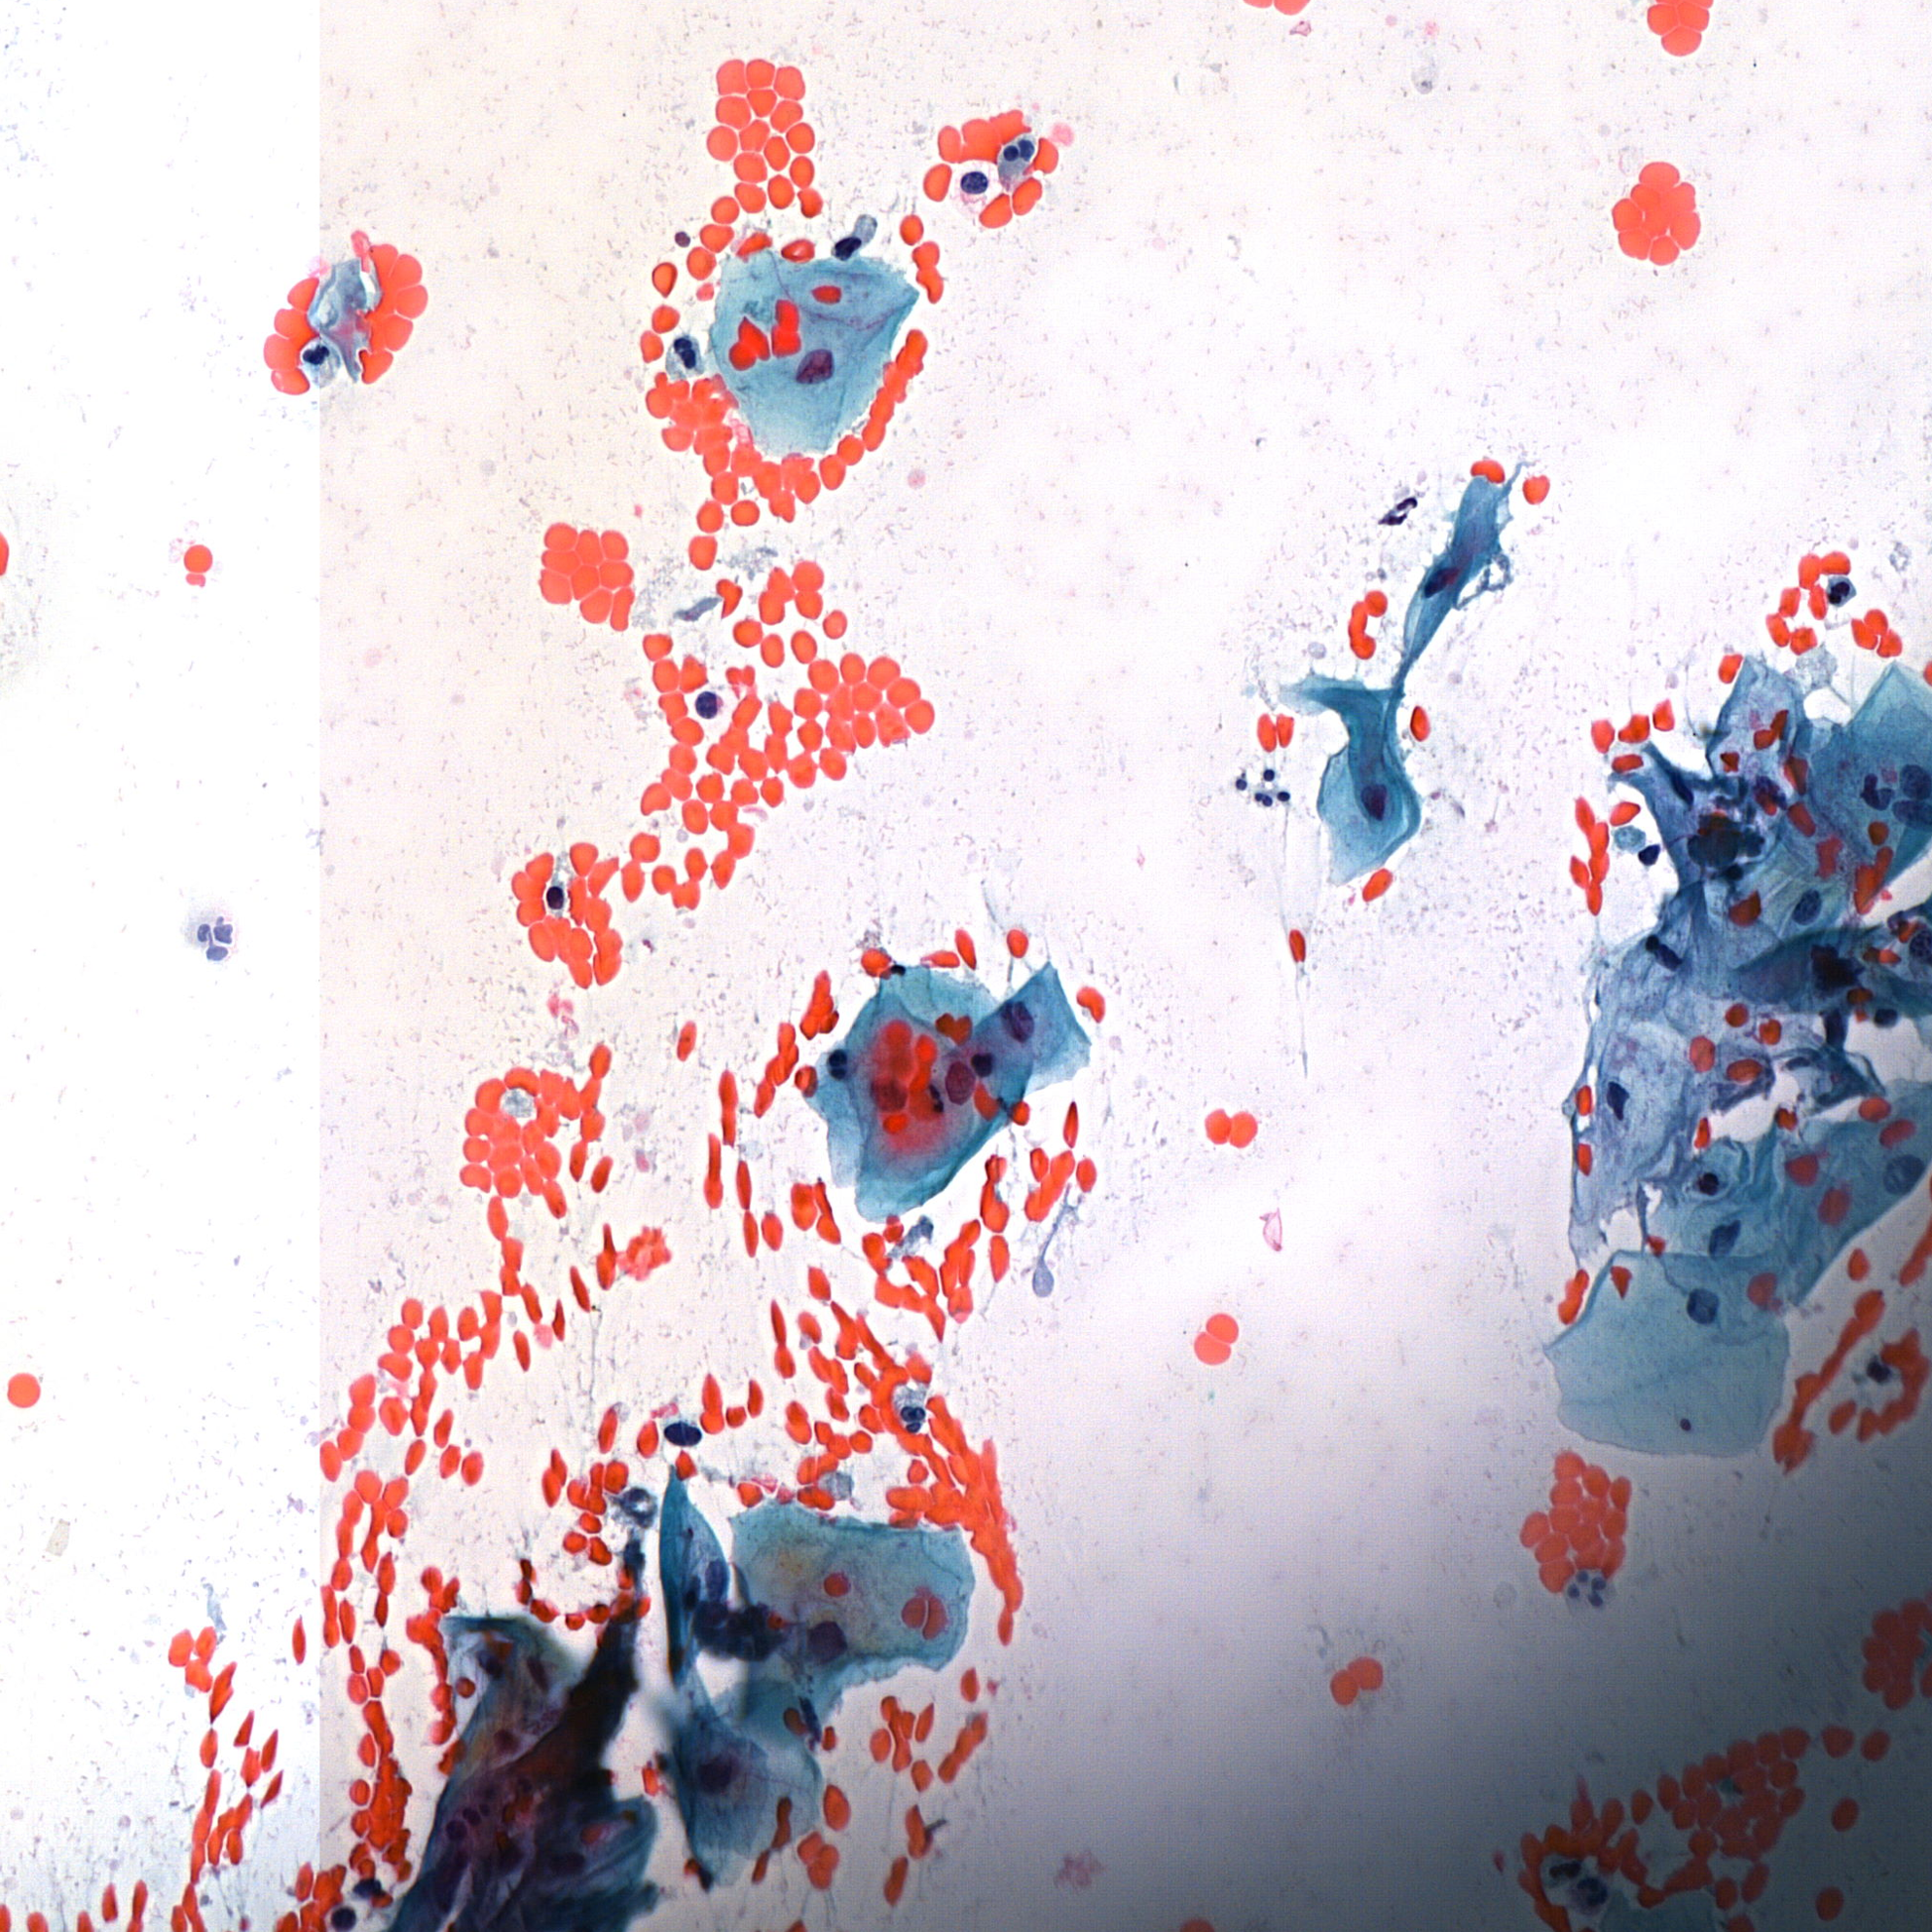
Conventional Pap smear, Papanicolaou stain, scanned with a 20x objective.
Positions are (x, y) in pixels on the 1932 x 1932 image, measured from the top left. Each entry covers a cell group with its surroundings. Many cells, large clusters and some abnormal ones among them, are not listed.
1. Negative for intraepithelial lesion or malignancy (NILM): (822, 371)
2. Epithelial cell abnormality: (1368, 783)
3. Negative for intraepithelial lesion or malignancy (NILM): (506, 1695)
4. Negative for intraepithelial lesion or malignancy (NILM): (740, 1758)